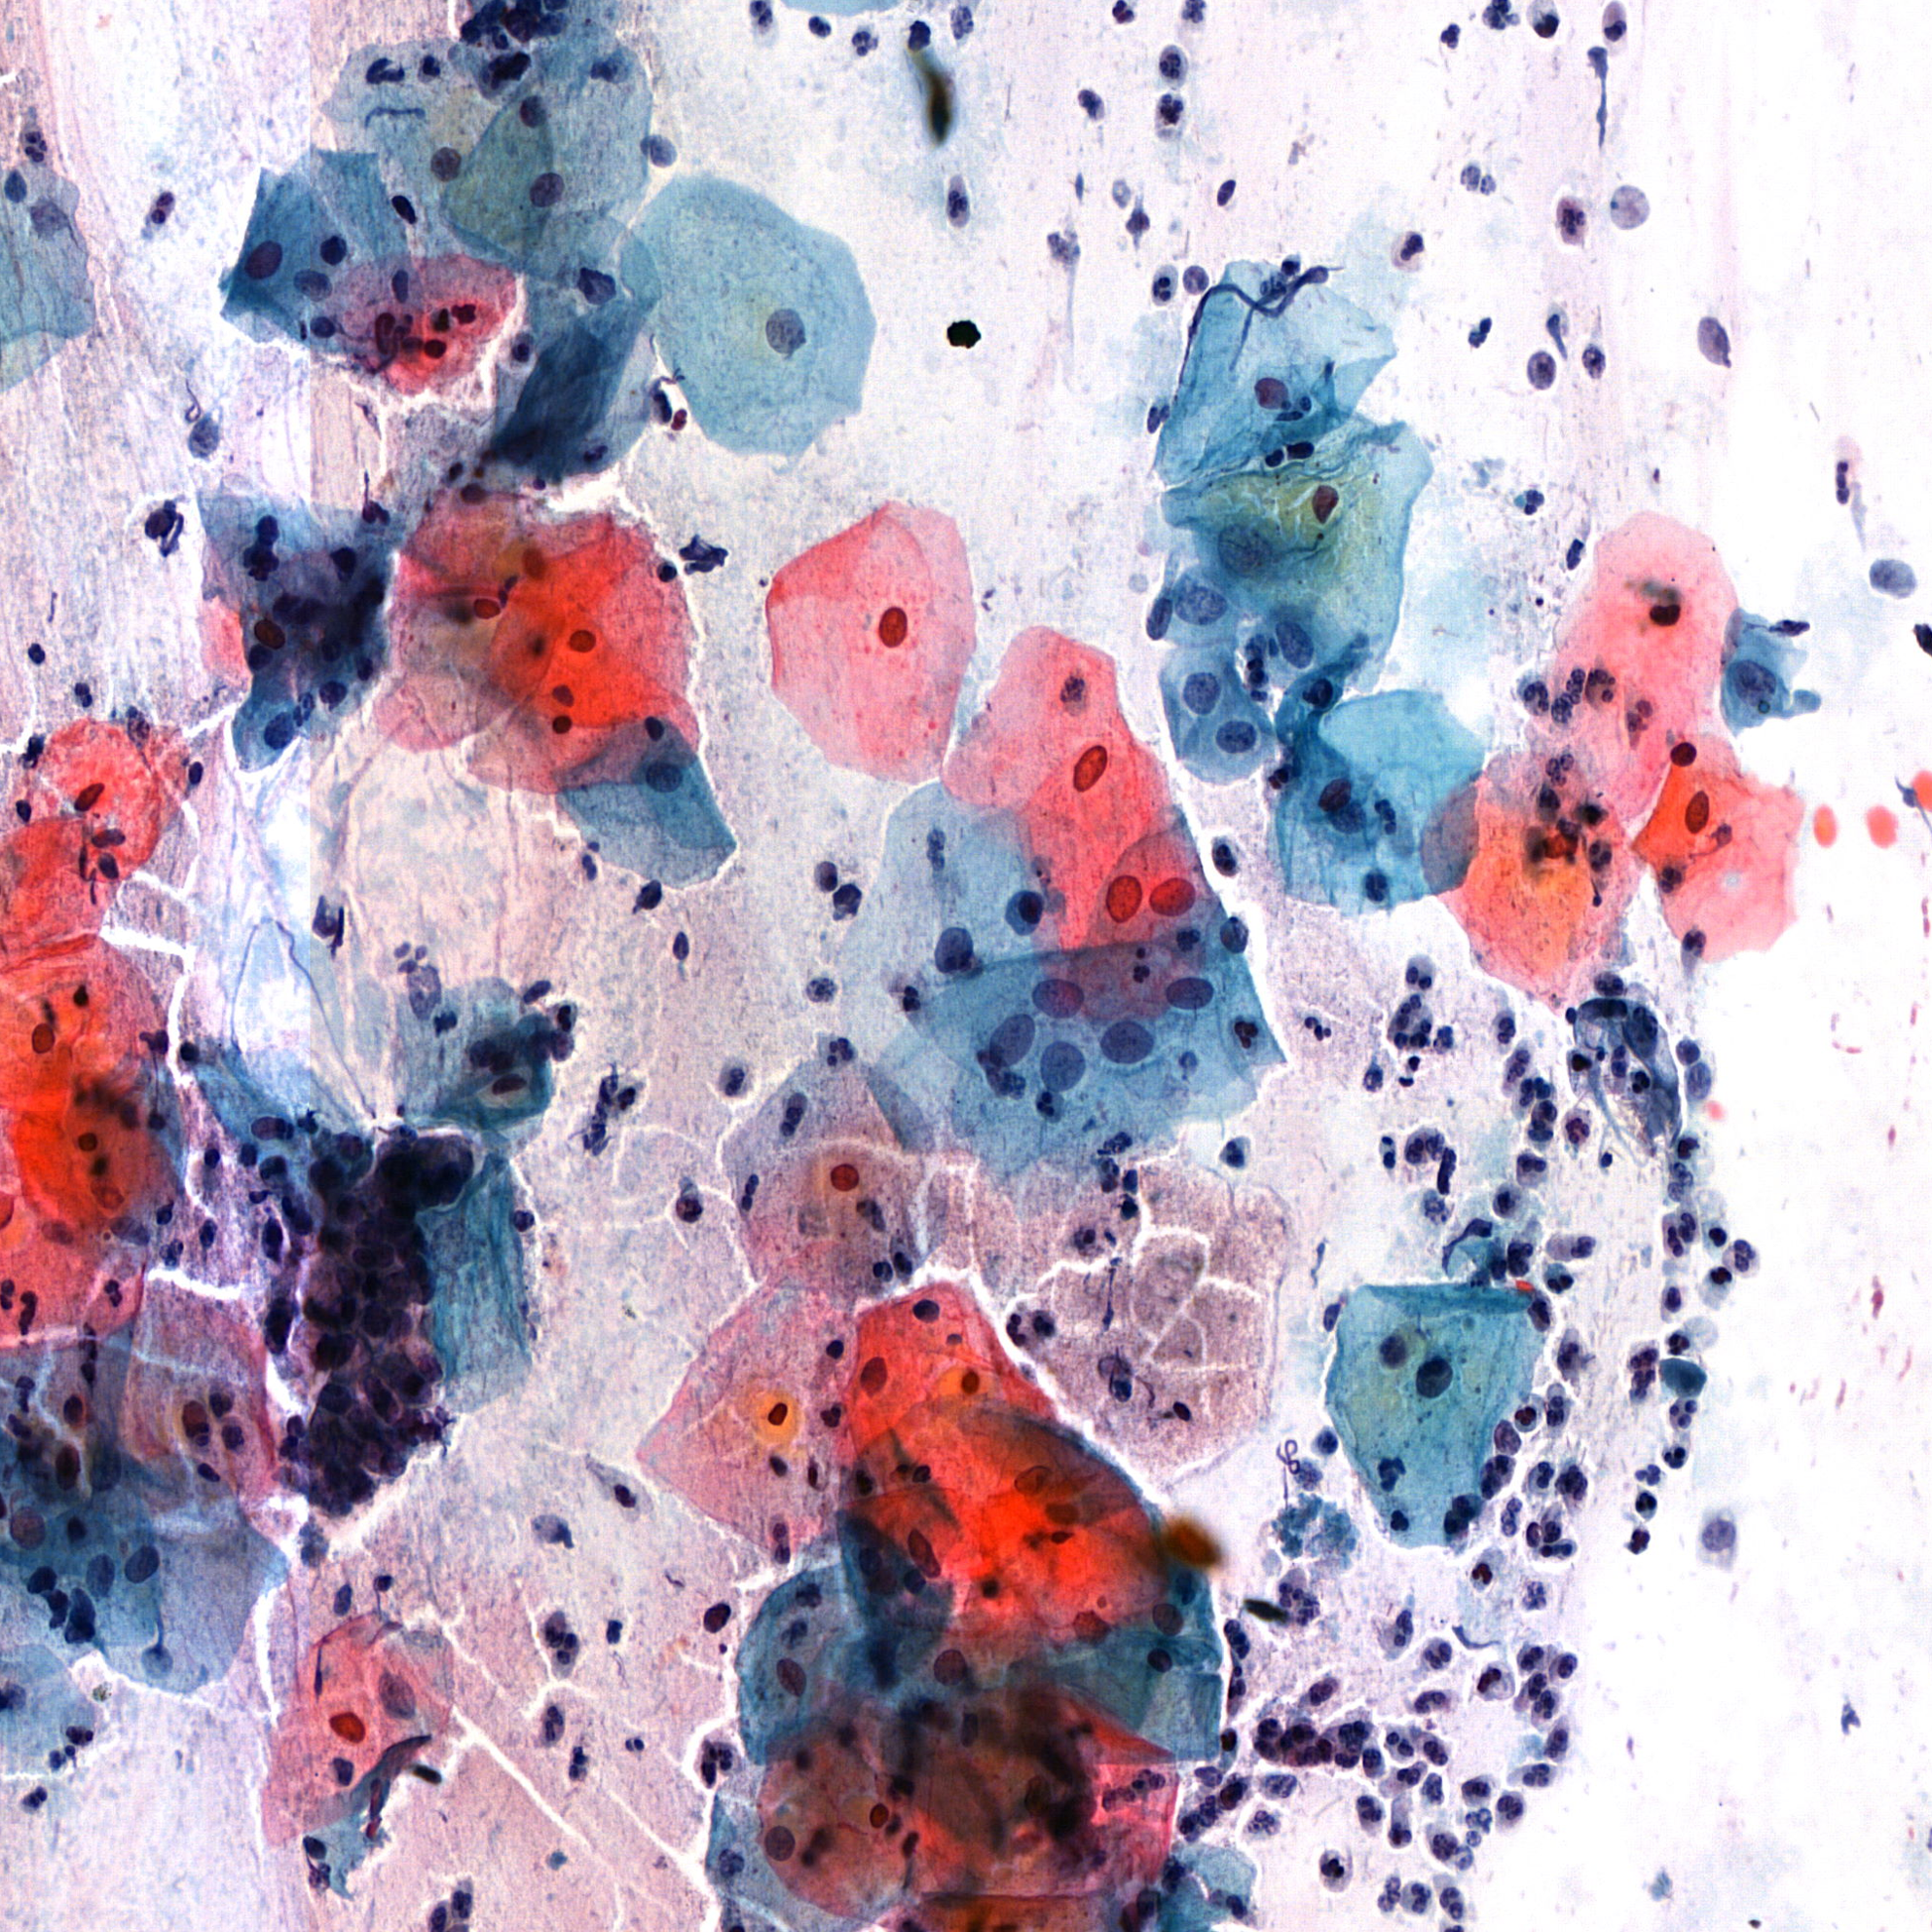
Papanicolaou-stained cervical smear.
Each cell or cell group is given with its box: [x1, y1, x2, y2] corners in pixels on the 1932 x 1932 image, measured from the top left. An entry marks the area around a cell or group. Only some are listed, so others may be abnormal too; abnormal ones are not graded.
1. Negative for intraepithelial lesion or malignancy (NILM): [532, 88, 966, 545]
2. Negative for intraepithelial lesion or malignancy (NILM): [682, 418, 1065, 863]